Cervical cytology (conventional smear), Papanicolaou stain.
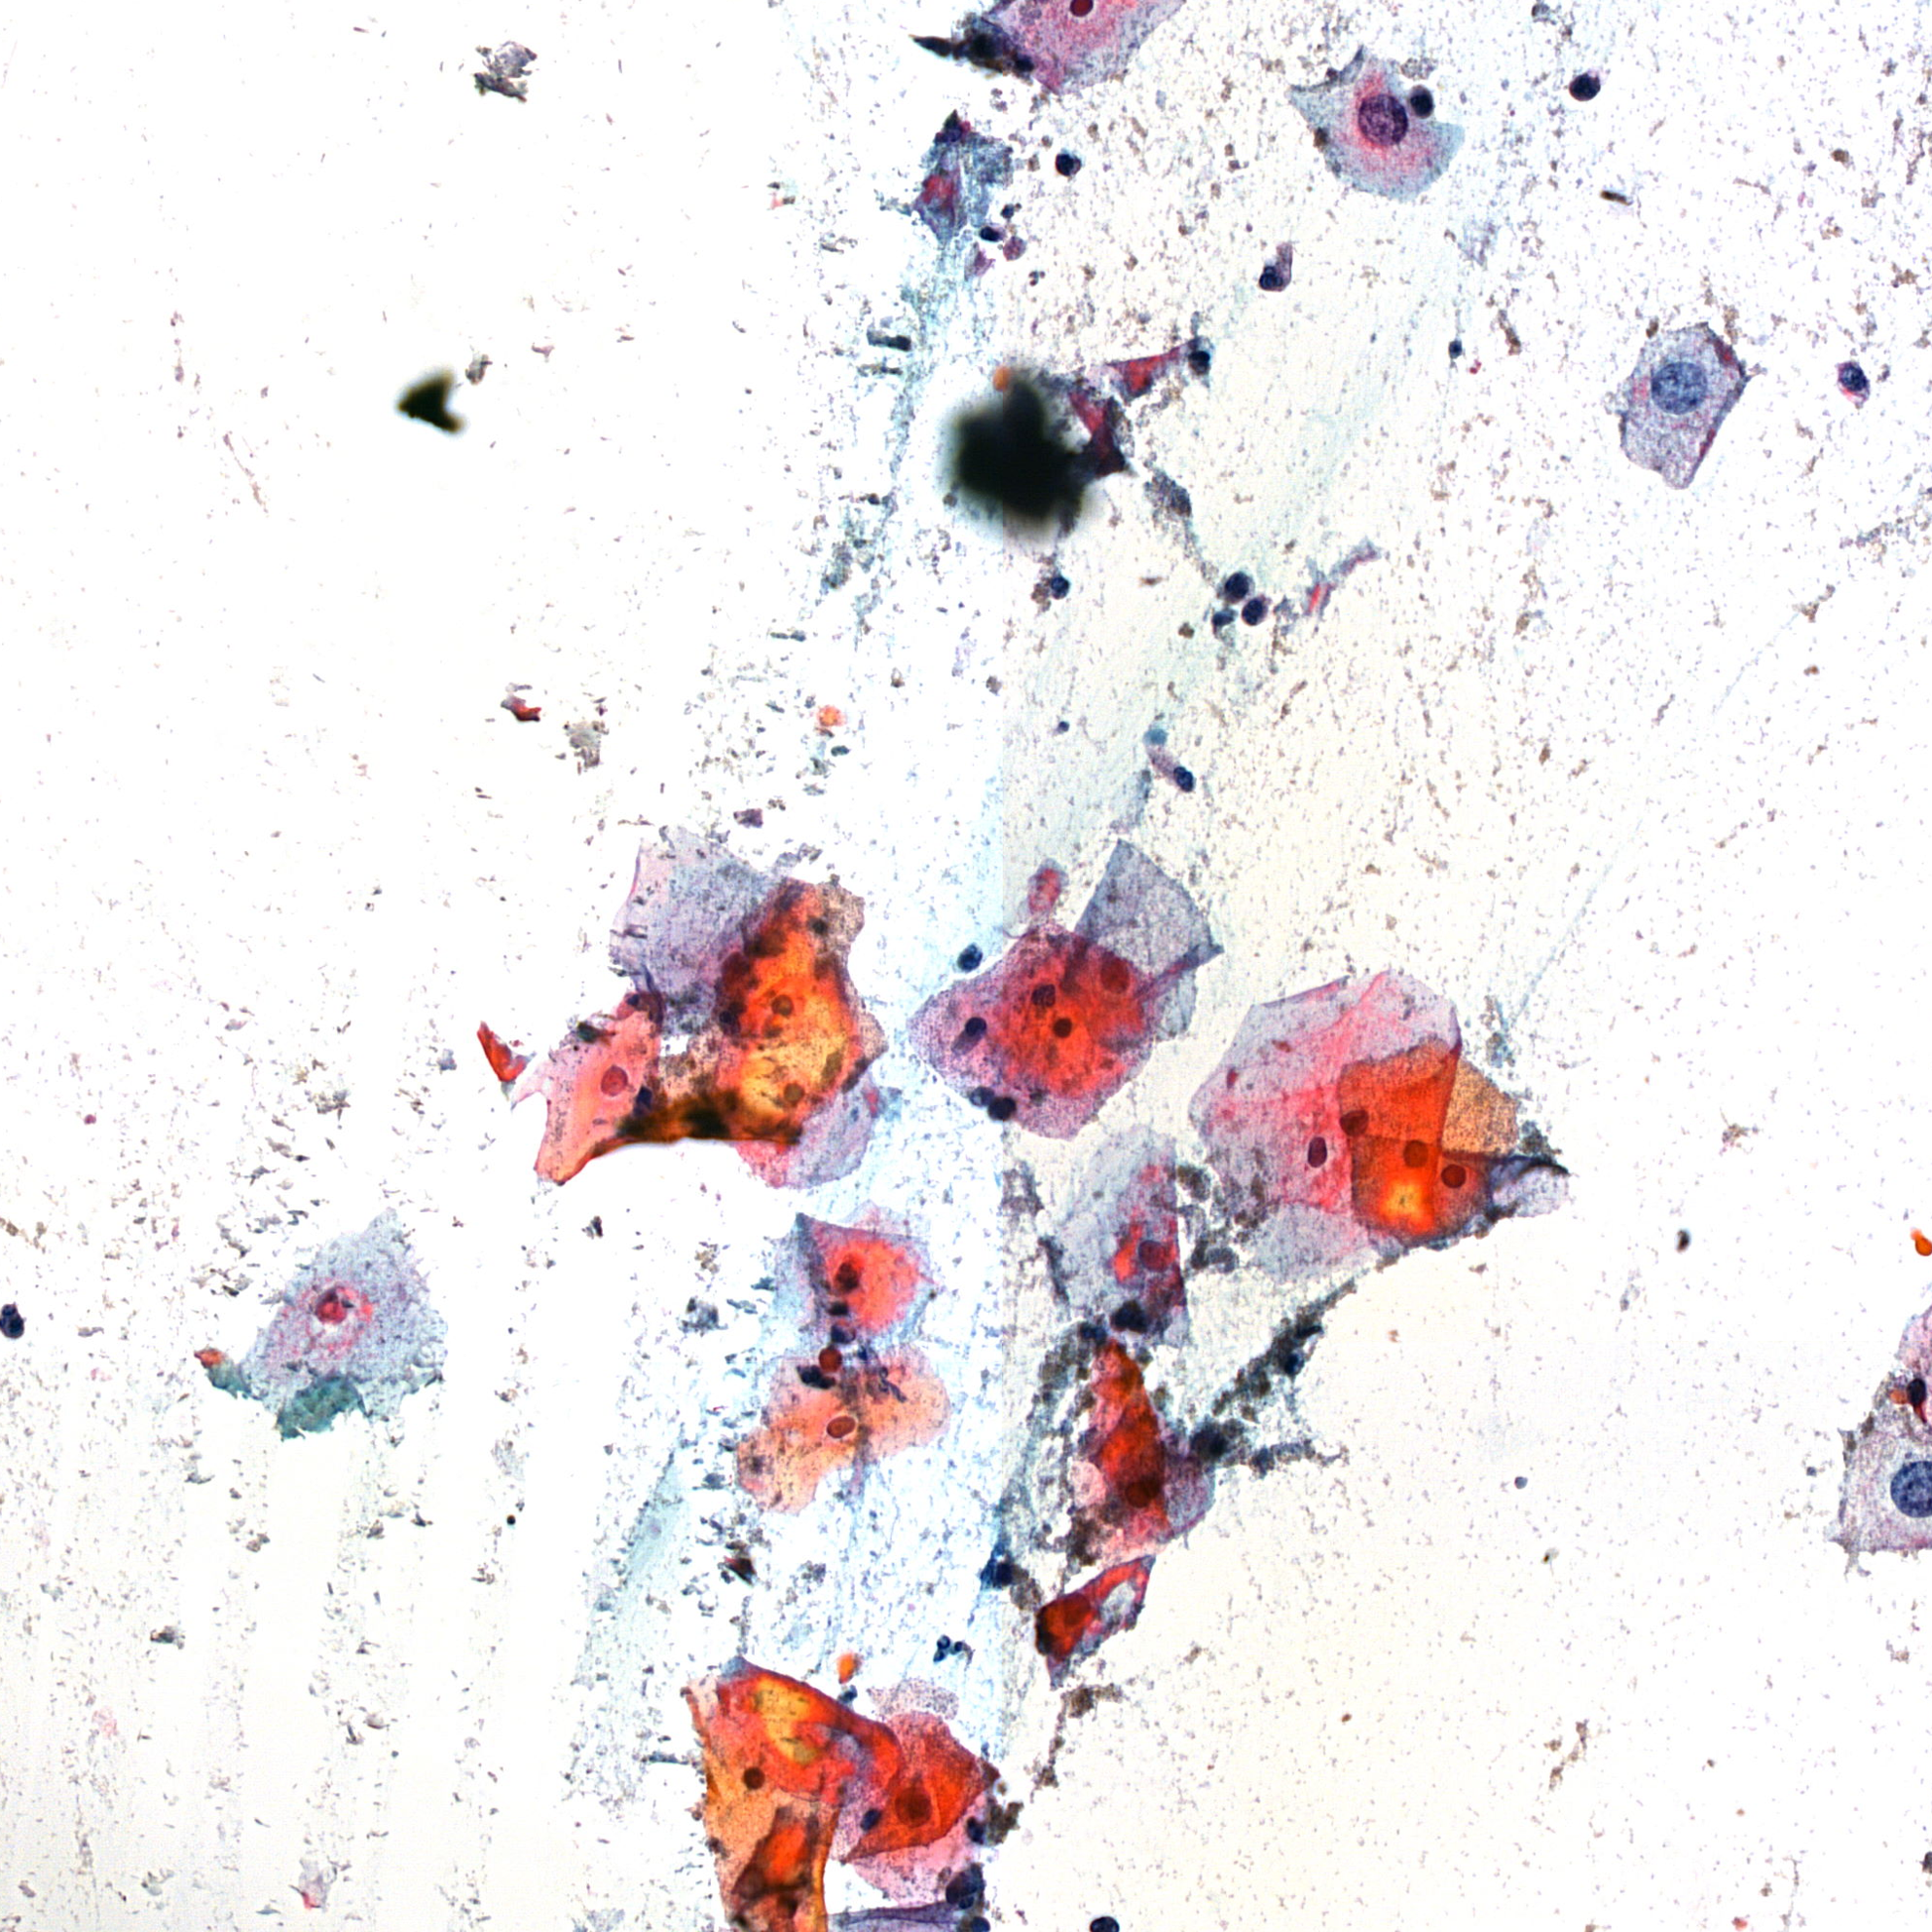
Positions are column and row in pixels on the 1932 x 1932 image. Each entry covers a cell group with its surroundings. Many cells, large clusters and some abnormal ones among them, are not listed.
1. Abnormal cells (epithelial cell abnormality): column 1378, row 122
2. Abnormal cells (epithelial cell abnormality): column 1685, row 400
3. Normal, NILM: column 723, row 942
4. Normal, NILM: column 1065, row 995
5. Normal, NILM: column 689, row 1073